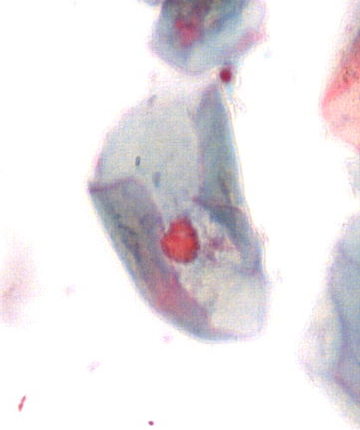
Papanicolaou-stained cervical smear.
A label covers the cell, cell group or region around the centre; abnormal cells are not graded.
Read as normal cells (NILM).